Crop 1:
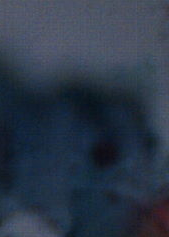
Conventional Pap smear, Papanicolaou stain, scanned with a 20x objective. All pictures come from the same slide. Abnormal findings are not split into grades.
{"screening_result": "not interpretable"}
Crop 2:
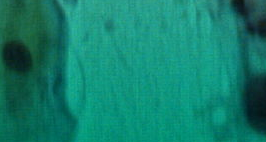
{"screening_result": "not interpretable"}
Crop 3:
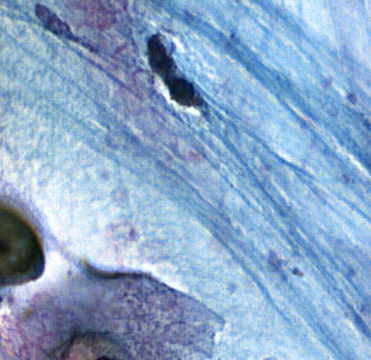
{"screening_result": "not interpretable"}
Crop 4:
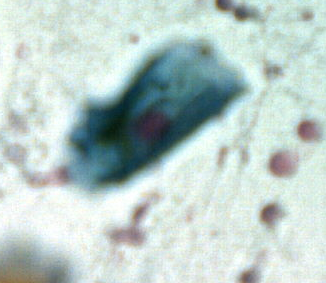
{"screening_result": "not interpretable"}
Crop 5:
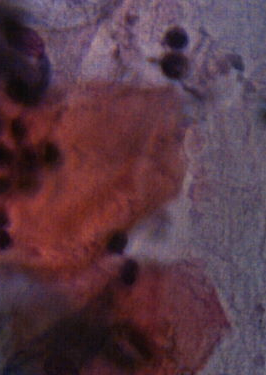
{"screening_result": "not interpretable"}
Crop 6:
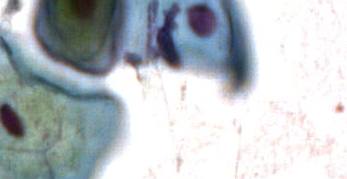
{"screening_result": "not interpretable"}
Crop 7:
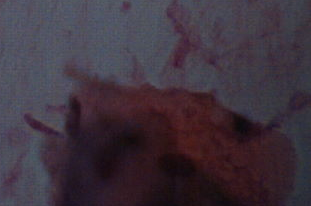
{"screening_result": "not interpretable"}
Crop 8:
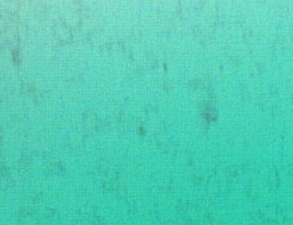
{"screening_result": "not interpretable"}